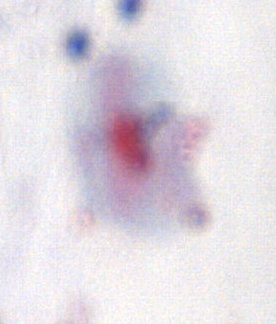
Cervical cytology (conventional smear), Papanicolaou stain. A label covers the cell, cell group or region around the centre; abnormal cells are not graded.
Not suitable for evaluation.